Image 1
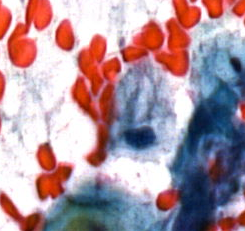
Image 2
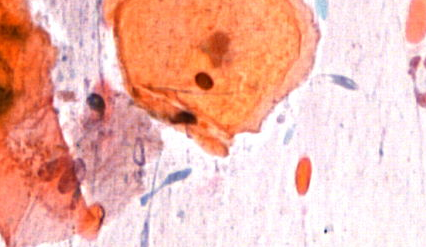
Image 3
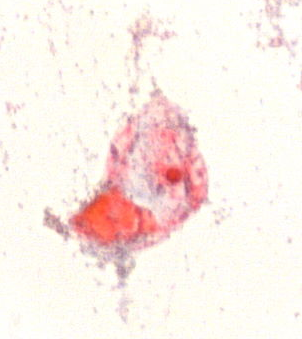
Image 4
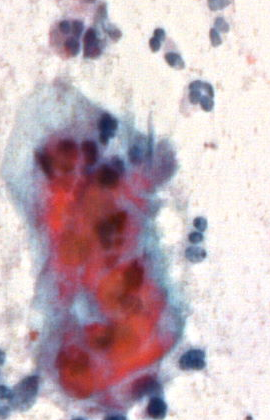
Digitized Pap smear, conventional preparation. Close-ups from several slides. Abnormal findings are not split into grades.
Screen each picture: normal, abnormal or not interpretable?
Image 1: negative for intraepithelial lesion or malignancy (NILM)
Image 2: negative for intraepithelial lesion or malignancy (NILM)
Image 3: unsuitable for assessment
Image 4: unsuitable for assessment